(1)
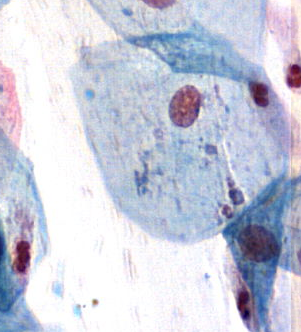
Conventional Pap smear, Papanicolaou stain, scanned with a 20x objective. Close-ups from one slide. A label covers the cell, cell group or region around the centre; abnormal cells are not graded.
Screening result: negative for intraepithelial lesion or malignancy (NILM)
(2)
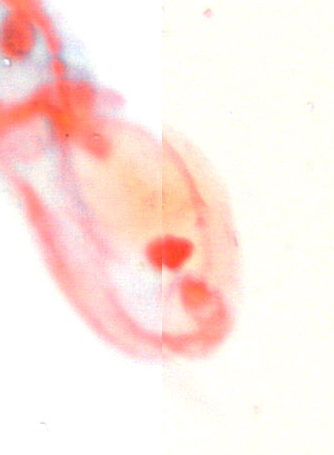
Screening result: abnormal cells (epithelial cell abnormality)
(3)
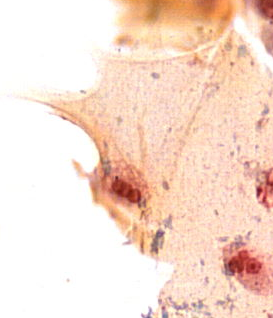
Screening result: abnormal cells (epithelial cell abnormality)
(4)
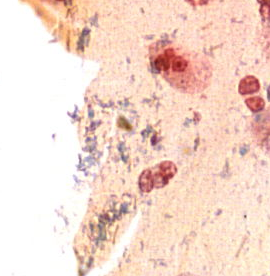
Screening result: abnormal cells (epithelial cell abnormality)
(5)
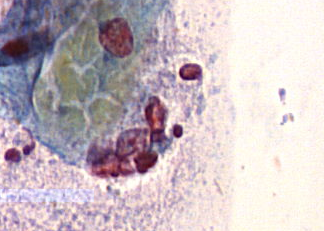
Screening result: negative for intraepithelial lesion or malignancy (NILM)
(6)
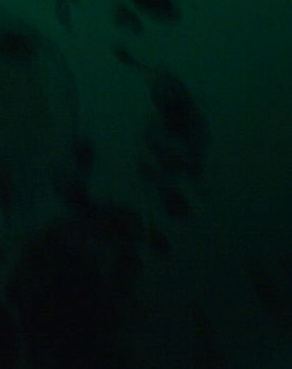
Screening result: unsuitable for assessment
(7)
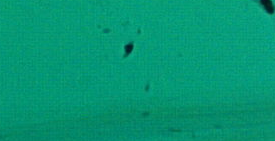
Screening result: unsuitable for assessment
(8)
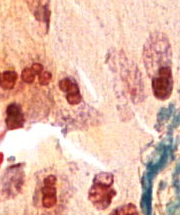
Screening result: unsuitable for assessment